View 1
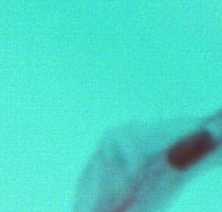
Digitized Pap smear, conventional preparation.
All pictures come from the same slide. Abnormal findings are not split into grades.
Classified as not interpretable.
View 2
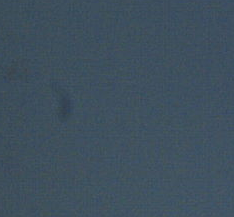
Read as not interpretable.
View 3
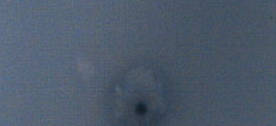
Classified as not interpretable.
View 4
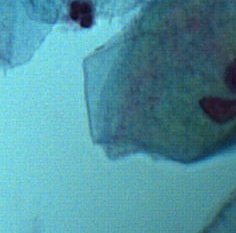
Classified as not interpretable.
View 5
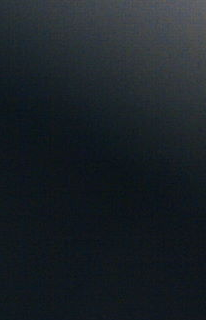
Seen here: not interpretable.